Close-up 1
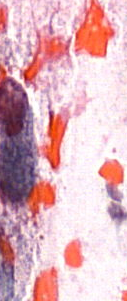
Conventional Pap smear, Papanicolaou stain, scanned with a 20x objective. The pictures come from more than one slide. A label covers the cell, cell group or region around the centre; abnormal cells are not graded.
{"screening_result": "not interpretable"}
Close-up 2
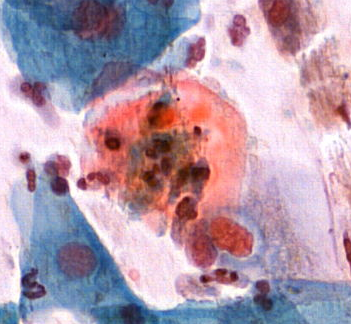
{"screening_result": "abnormal cells (epithelial cell abnormality)"}
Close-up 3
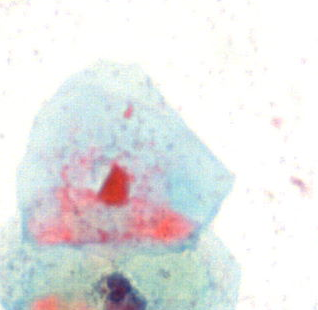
{"screening_result": "normal cells (NILM)"}
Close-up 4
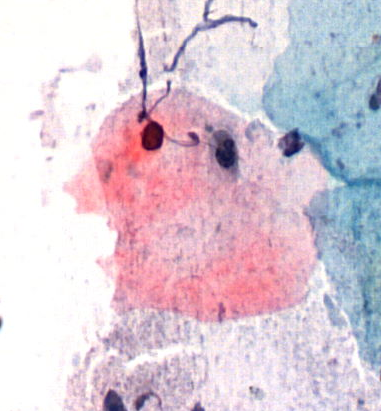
{"screening_result": "normal cells (NILM)"}
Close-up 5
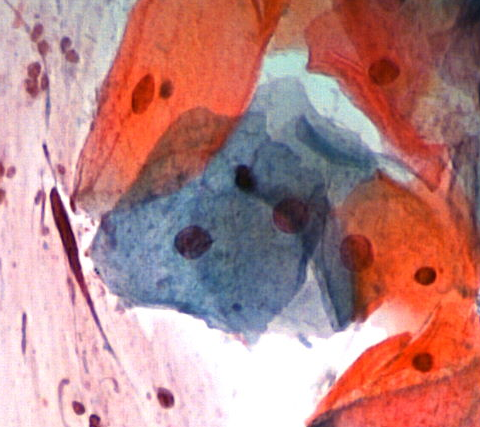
{"screening_result": "normal cells (NILM)"}
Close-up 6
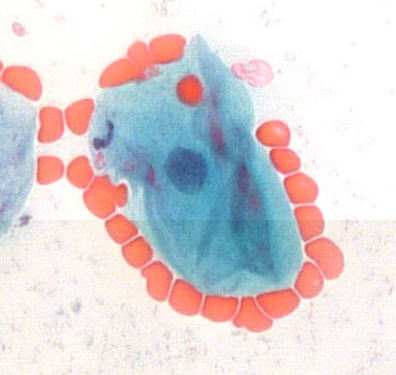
{"screening_result": "normal cells (NILM)"}
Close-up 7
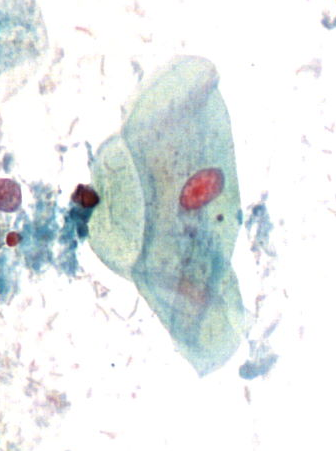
{"screening_result": "normal cells (NILM)"}
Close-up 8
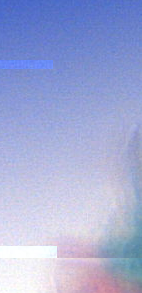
{"screening_result": "not interpretable"}